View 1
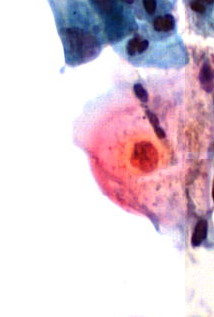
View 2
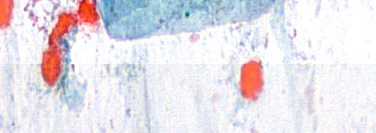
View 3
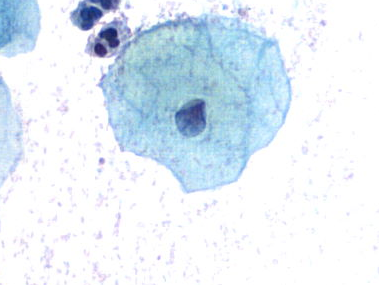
Digitized Pap smear, conventional preparation.
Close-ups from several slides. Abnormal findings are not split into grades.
View 1: normal cells (NILM)
View 2: not interpretable
View 3: normal cells (NILM)